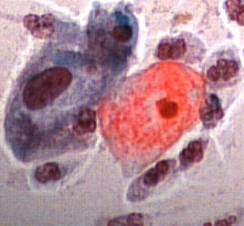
Papanicolaou-stained cervical smear.
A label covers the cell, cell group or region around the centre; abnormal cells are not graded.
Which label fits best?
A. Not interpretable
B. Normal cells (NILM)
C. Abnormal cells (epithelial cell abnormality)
C. Abnormal cells (epithelial cell abnormality)